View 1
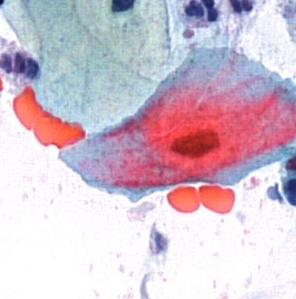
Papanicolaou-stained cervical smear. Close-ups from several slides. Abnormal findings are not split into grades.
Read as abnormal epithelial cells.
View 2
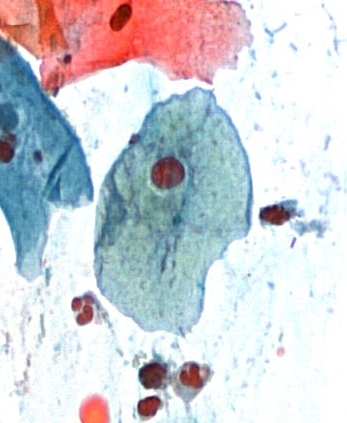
Read as no epithelial abnormality (NILM).
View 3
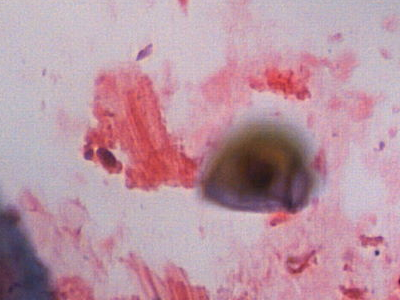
Read as unsuitable for assessment.
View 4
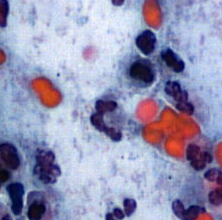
Unsuitable for assessment.
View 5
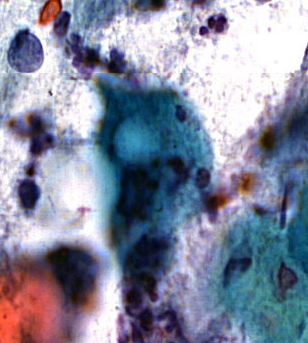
Unsuitable for assessment.